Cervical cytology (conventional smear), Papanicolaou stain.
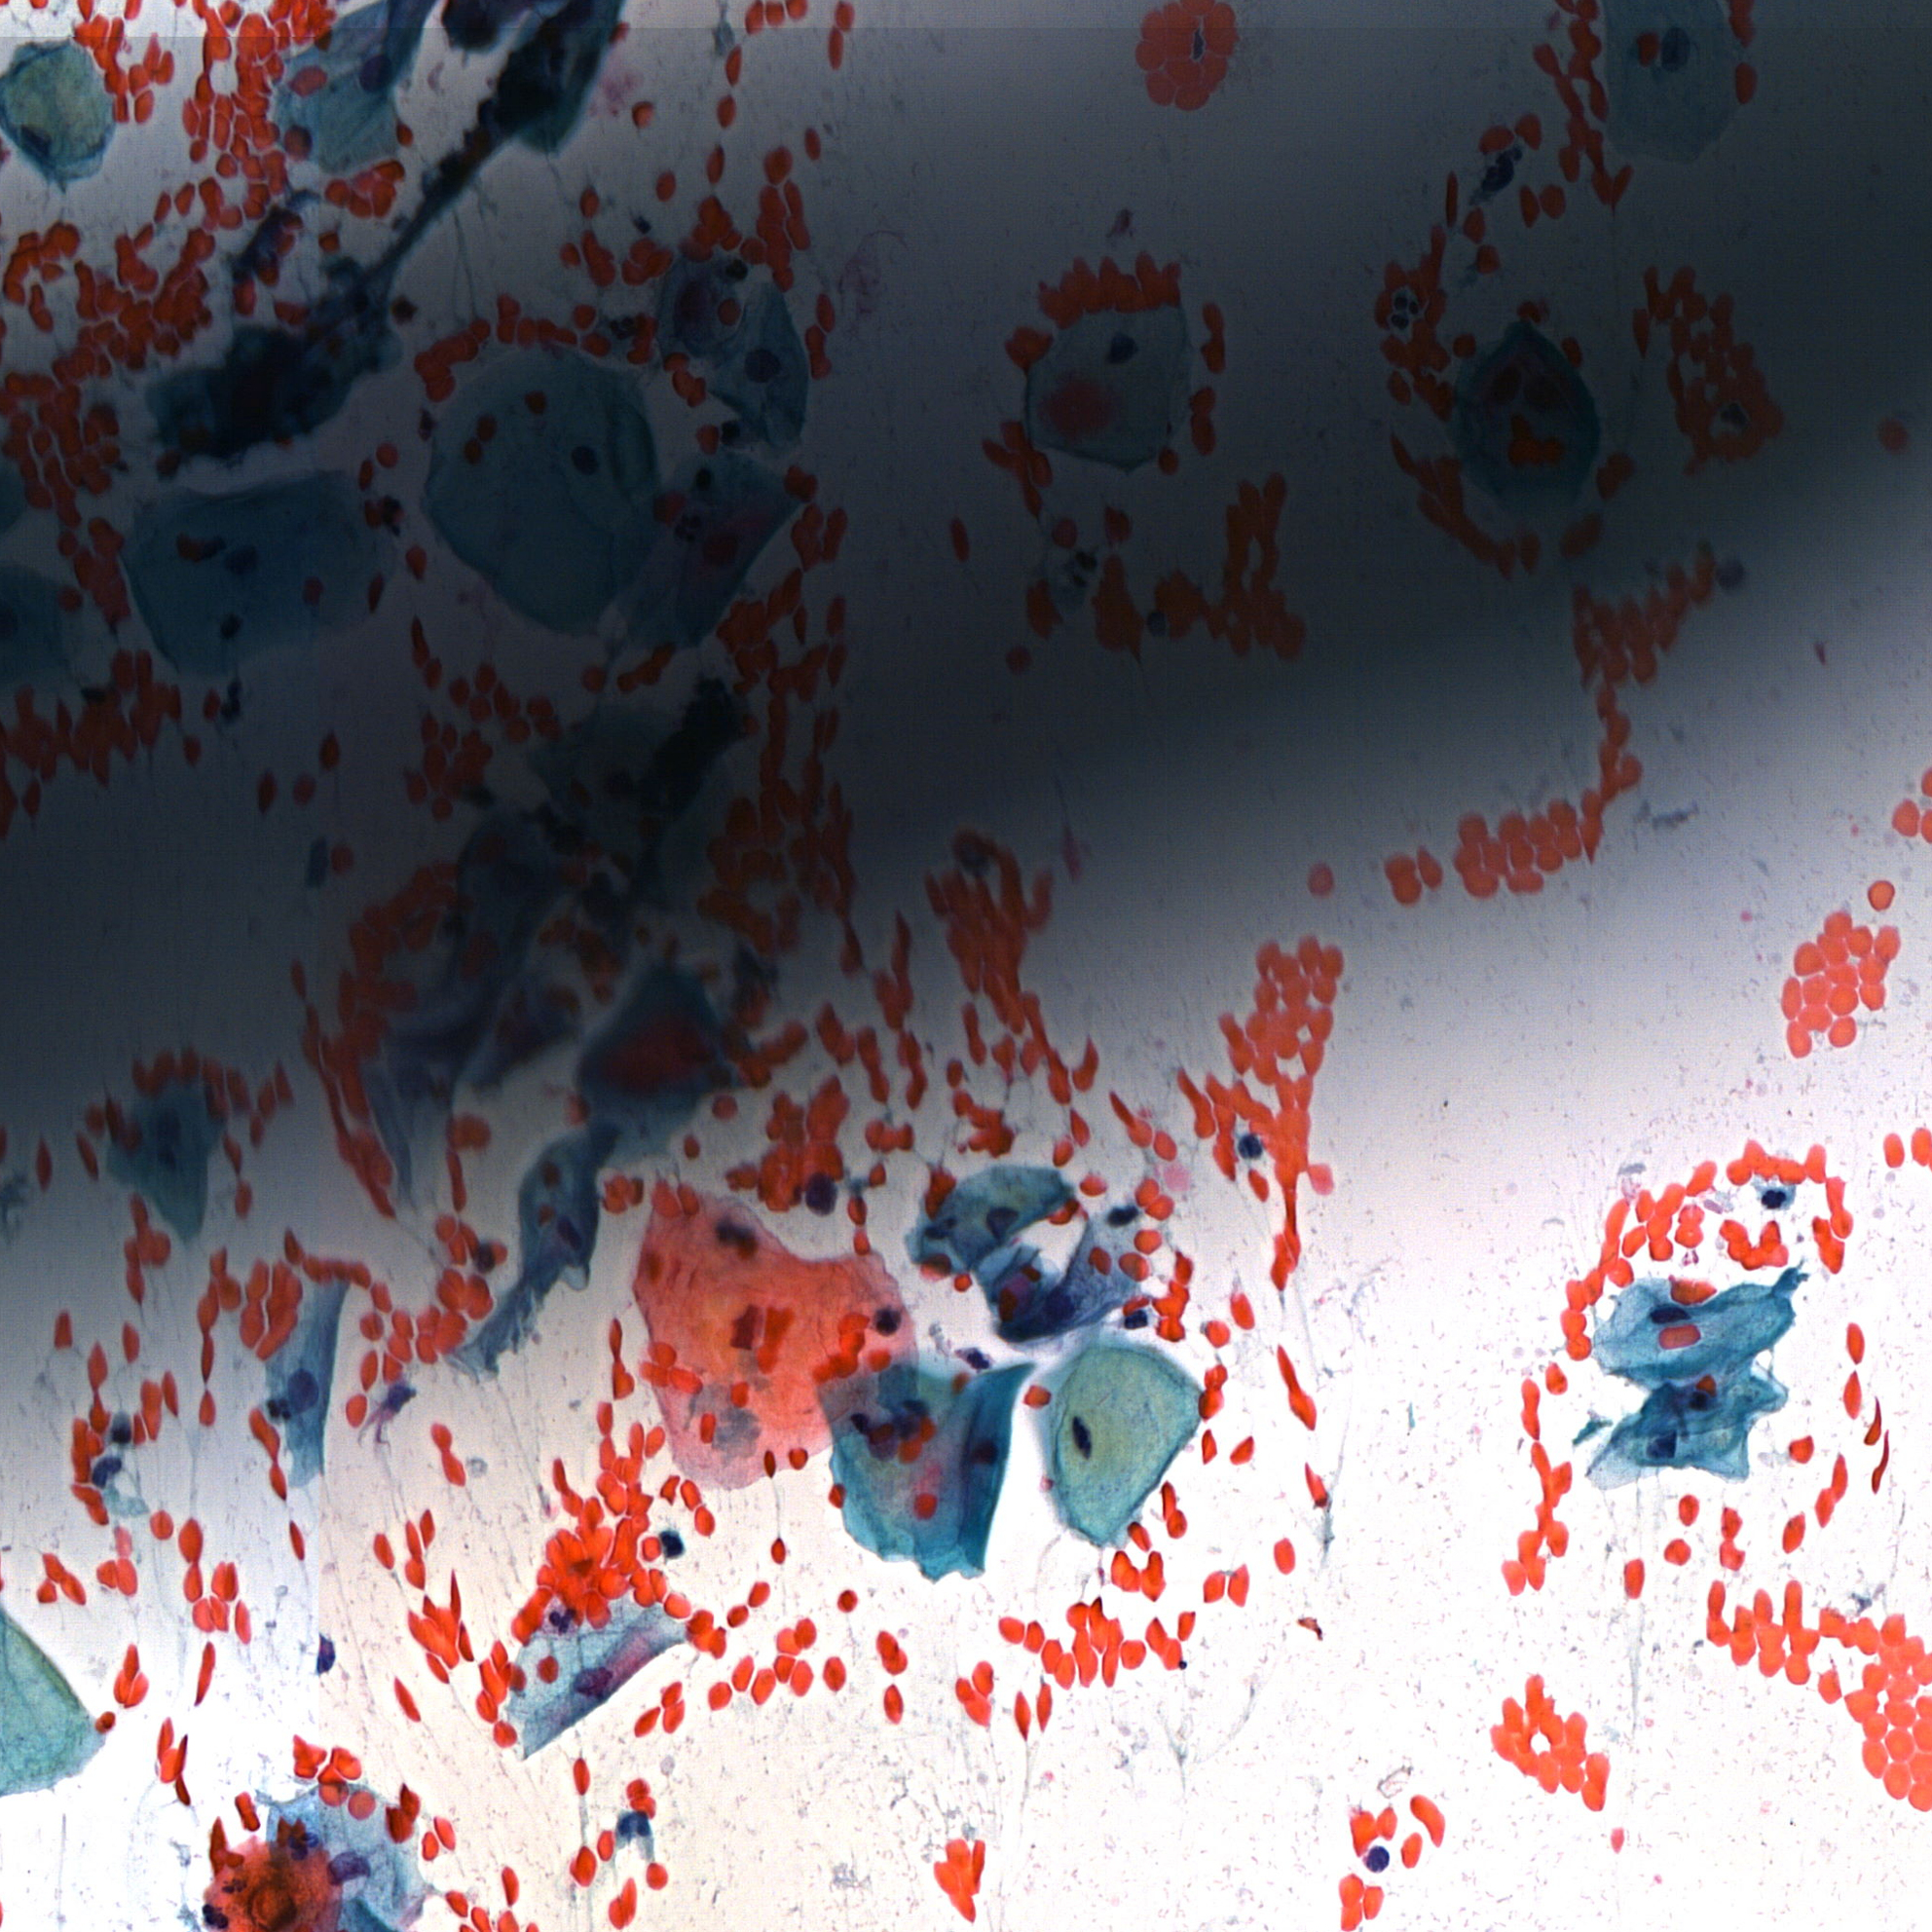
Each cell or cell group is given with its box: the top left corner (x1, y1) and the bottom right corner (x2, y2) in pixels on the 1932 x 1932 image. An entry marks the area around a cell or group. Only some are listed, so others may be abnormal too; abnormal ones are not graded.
- x1=113, y1=1723, x2=501, y2=1932: epithelial cell abnormality